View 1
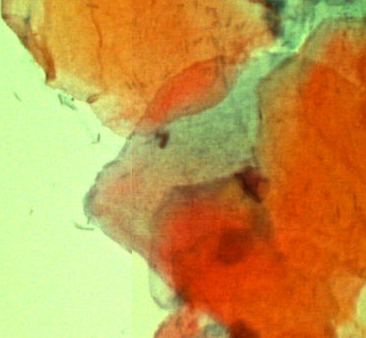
Conventional Pap smear, Papanicolaou stain, scanned with a 20x objective.
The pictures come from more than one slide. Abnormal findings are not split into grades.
{"screening_result": "normal cells (NILM)"}
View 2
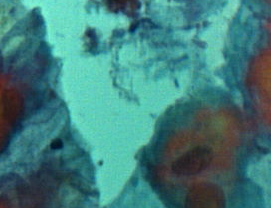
{"screening_result": "not interpretable"}
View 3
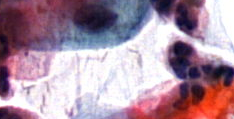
{"screening_result": "not interpretable"}
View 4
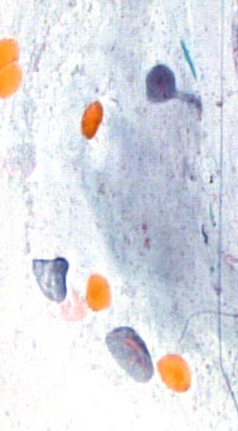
{"screening_result": "not interpretable"}
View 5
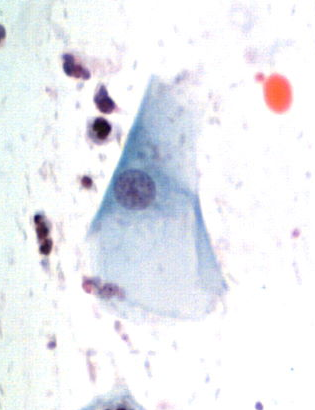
{"screening_result": "normal cells (NILM)"}